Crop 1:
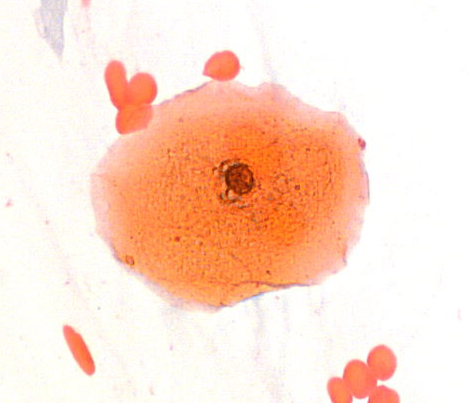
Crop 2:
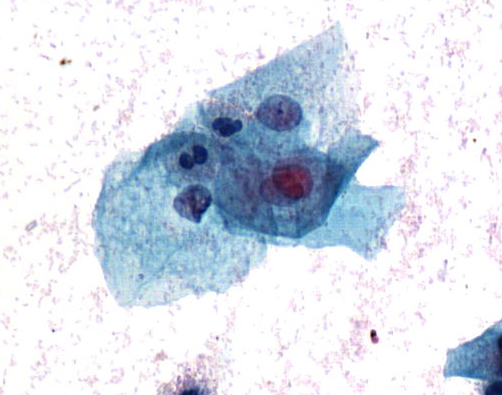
Cervical cytology (conventional smear), Papanicolaou stain.
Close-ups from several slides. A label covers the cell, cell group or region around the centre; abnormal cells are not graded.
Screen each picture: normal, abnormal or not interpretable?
Crop 1: normal, NILM
Crop 2: epithelial cell abnormality